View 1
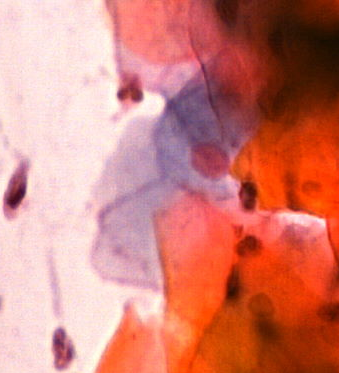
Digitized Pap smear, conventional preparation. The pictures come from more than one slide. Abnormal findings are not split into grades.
Screening result: normal, NILM
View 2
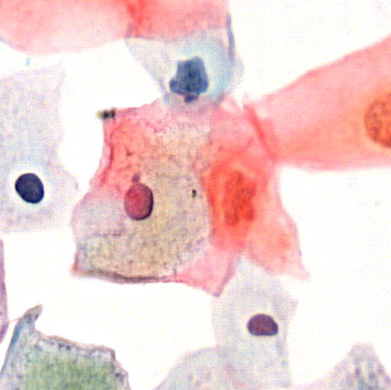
Screening result: normal, NILM